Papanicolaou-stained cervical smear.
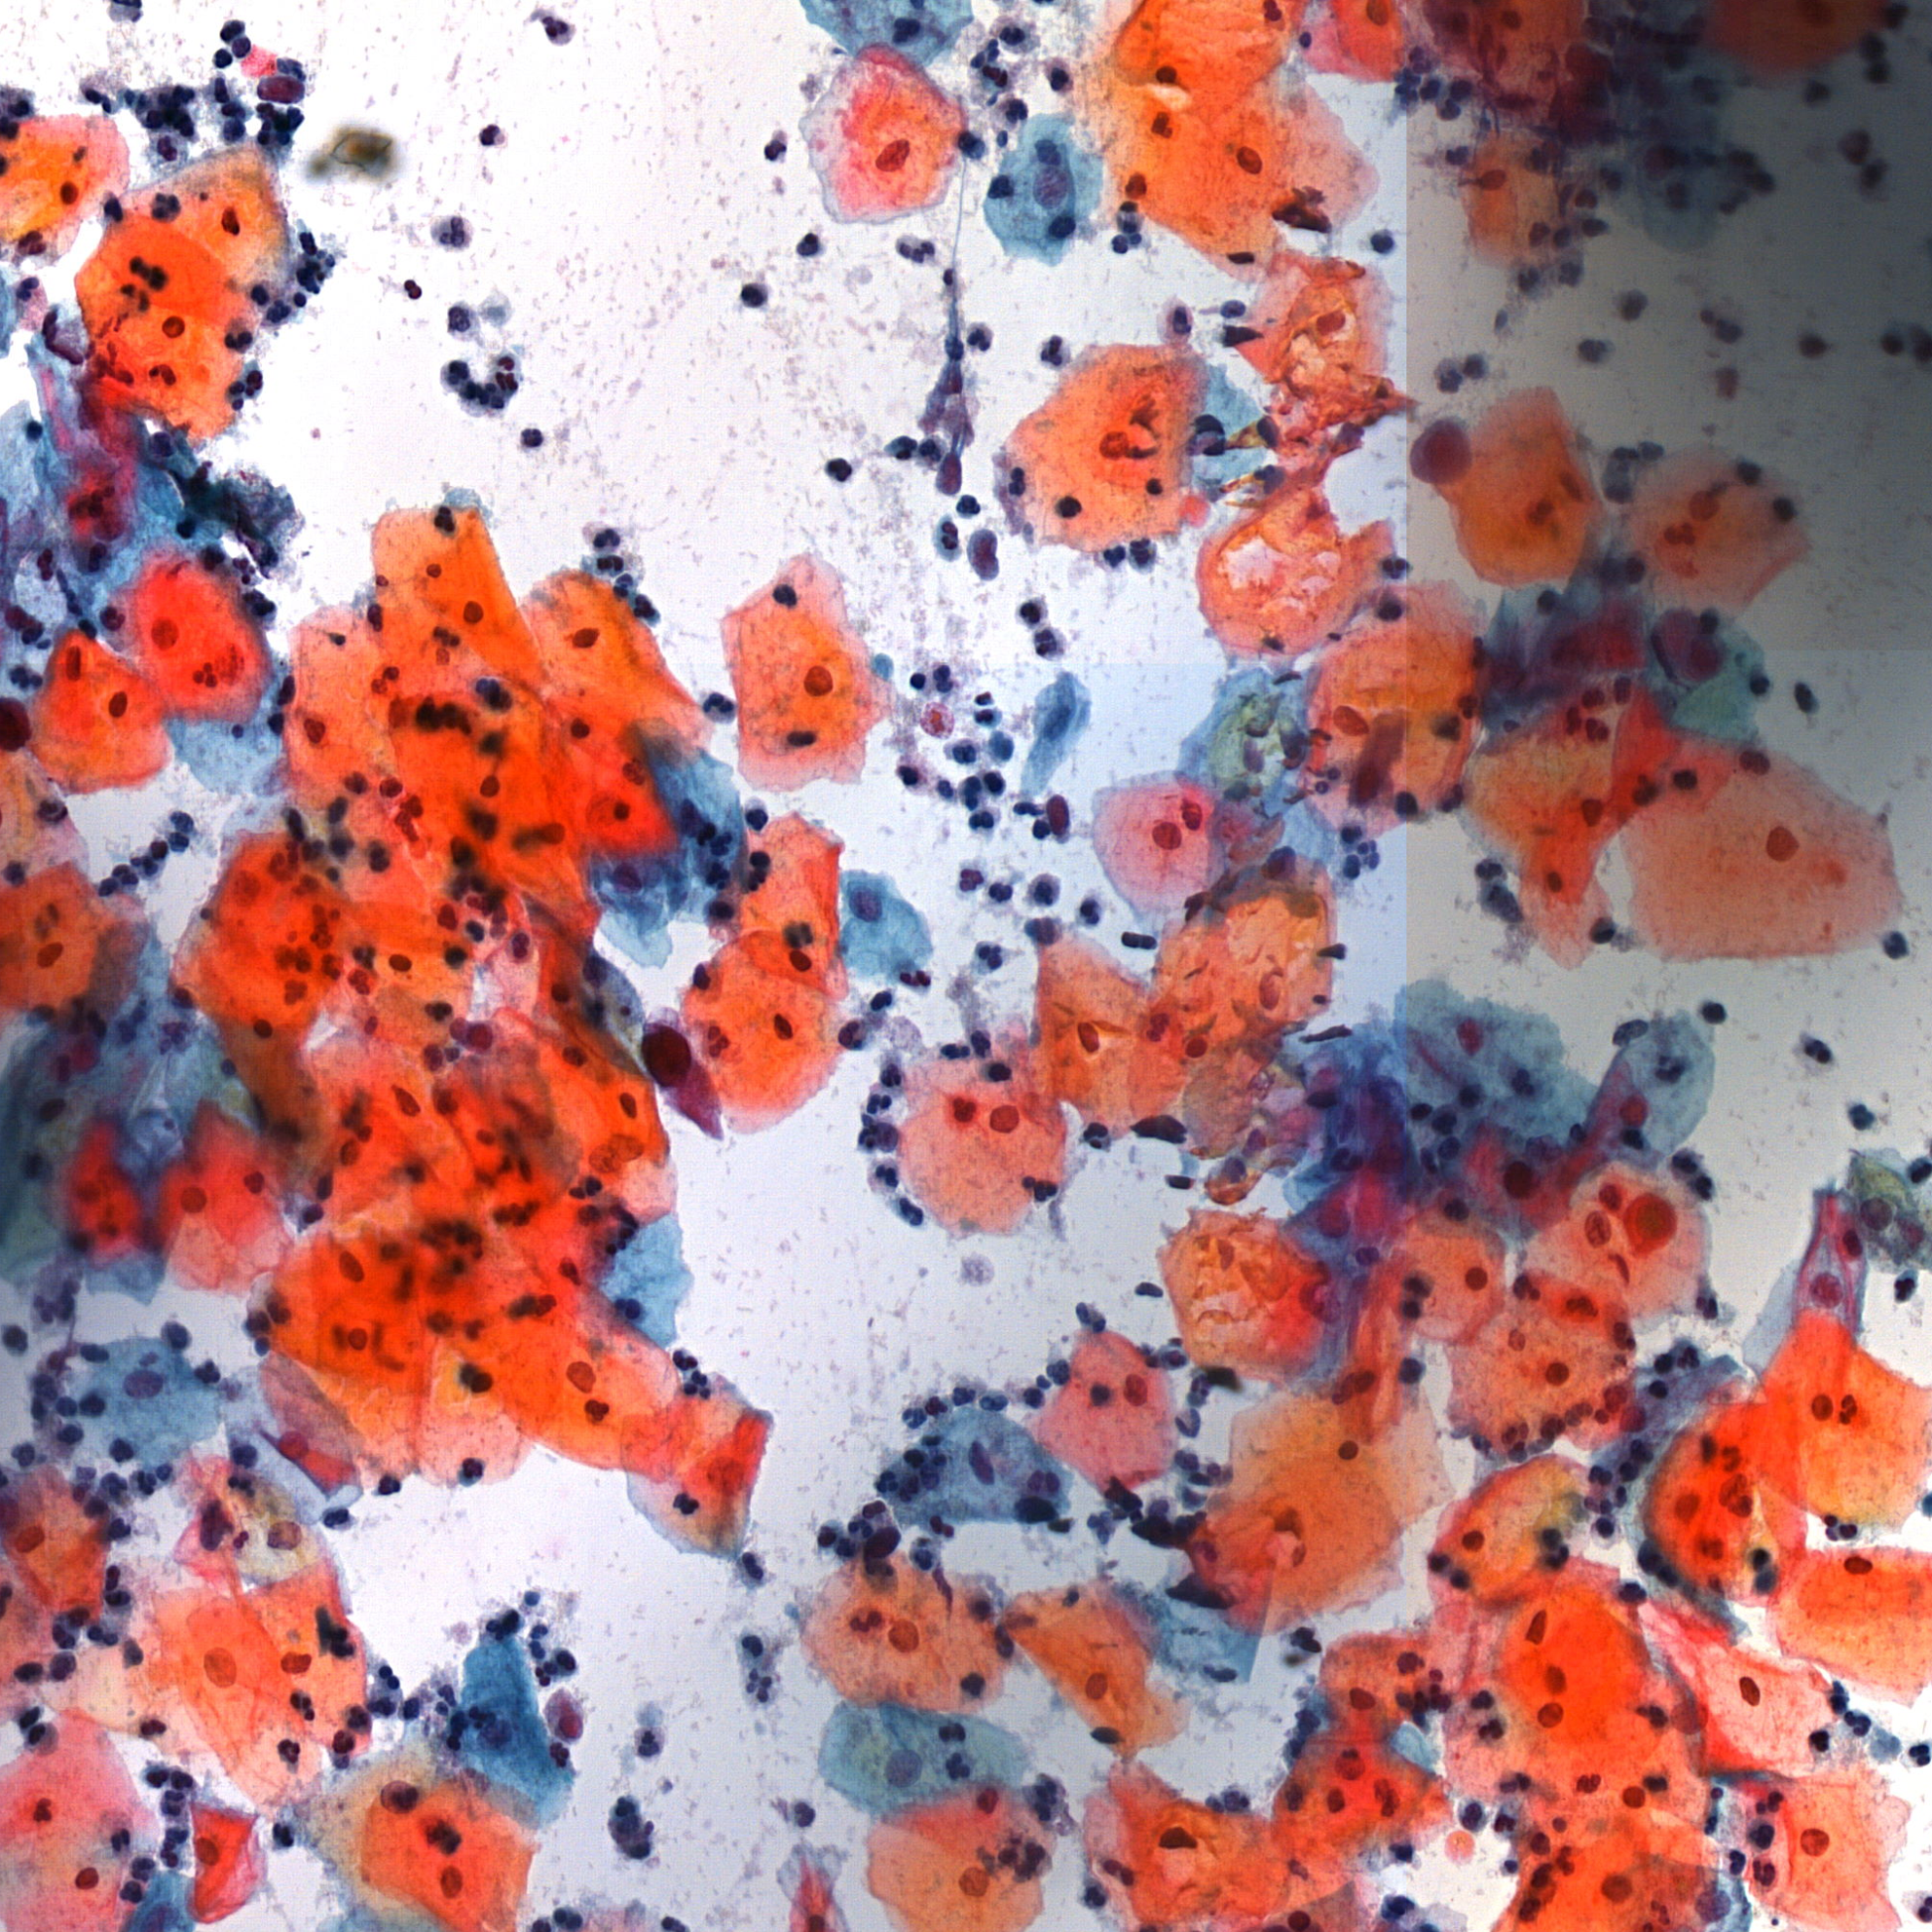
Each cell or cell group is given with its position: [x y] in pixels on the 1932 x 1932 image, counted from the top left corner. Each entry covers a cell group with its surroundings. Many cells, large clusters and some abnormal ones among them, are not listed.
Normal cells (NILM) at [887 39]
Normal cells (NILM) at [1043 188]
Normal cells (NILM) at [233 739]
Normal cells (NILM) at [37 824]
Normal cells (NILM) at [1198 837]
Not interpretable at [642 897]
Normal cells (NILM) at [915 947]
Normal cells (NILM) at [984 1089]
Normal cells (NILM) at [972 1173]
Normal cells (NILM) at [1918 1236]
Normal cells (NILM) at [1113 1410]
Normal cells (NILM) at [481 1729]
Normal cells (NILM) at [102 1808]